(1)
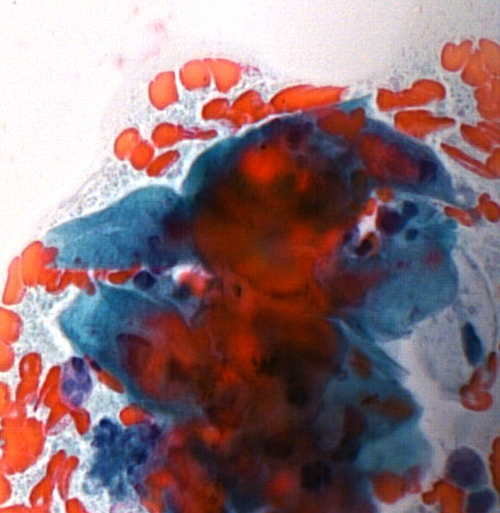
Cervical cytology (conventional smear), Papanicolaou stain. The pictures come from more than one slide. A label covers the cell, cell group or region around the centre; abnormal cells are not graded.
Interpretation: epithelial cell abnormality.
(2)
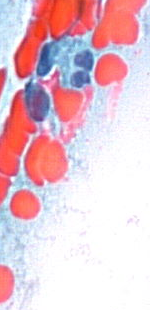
Interpretation: not suitable for evaluation.
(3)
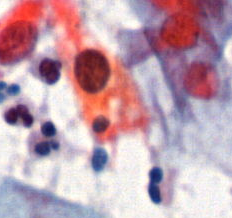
Interpretation: epithelial cell abnormality.
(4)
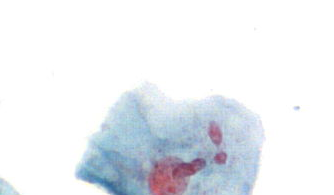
Interpretation: normal cells (NILM).